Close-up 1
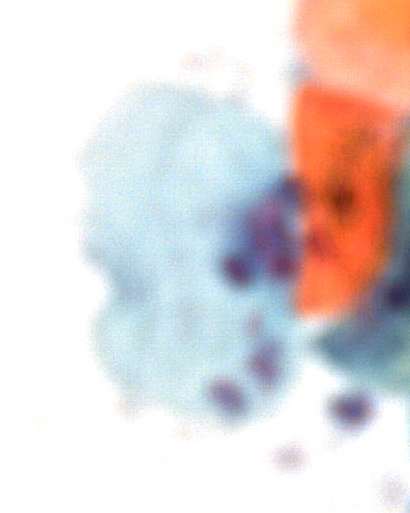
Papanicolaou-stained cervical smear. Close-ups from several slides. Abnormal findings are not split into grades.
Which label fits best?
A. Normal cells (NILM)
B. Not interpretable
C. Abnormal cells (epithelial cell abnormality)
B. Not interpretable
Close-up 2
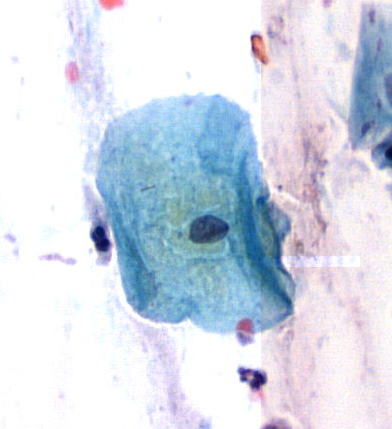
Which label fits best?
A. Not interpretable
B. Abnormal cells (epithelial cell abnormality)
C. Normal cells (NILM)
C. Normal cells (NILM)
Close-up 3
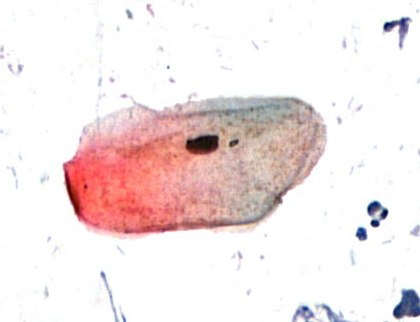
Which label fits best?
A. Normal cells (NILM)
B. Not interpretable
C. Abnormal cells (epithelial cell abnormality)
A. Normal cells (NILM)